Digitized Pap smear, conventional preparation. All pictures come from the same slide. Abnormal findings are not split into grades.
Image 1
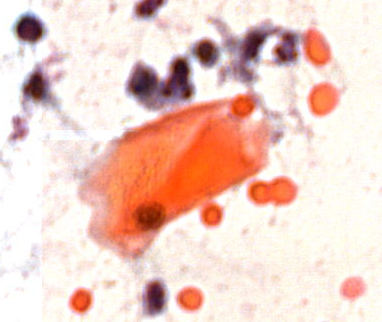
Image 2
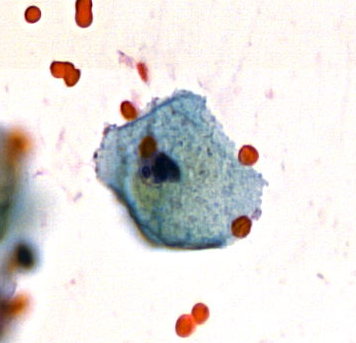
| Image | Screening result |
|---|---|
| 1 | normal, NILM |
| 2 | normal, NILM |